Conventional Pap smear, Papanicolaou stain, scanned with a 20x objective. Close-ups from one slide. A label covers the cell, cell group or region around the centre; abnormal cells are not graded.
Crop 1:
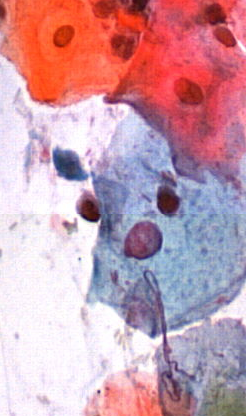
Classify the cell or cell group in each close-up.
Interpretation: no epithelial abnormality (NILM).
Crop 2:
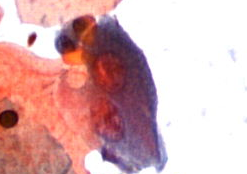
Seen here: abnormal epithelial cells.
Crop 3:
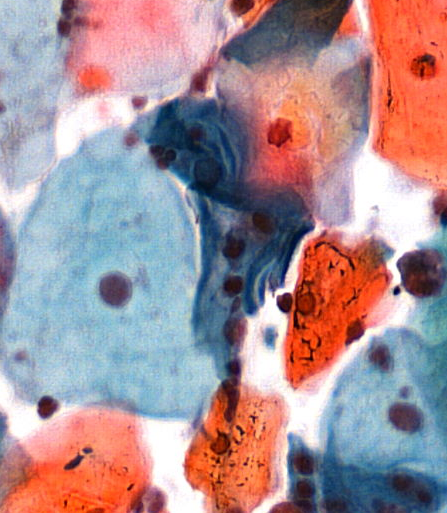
No epithelial abnormality (NILM).
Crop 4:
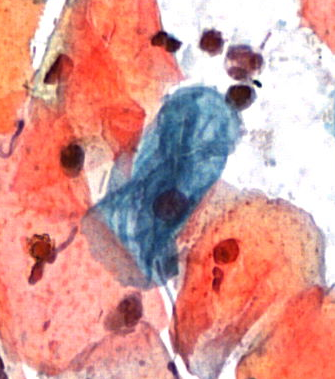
Interpretation: no epithelial abnormality (NILM).
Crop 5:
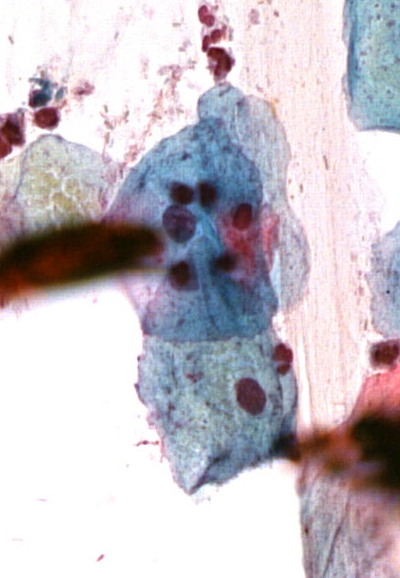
Interpretation: no epithelial abnormality (NILM).
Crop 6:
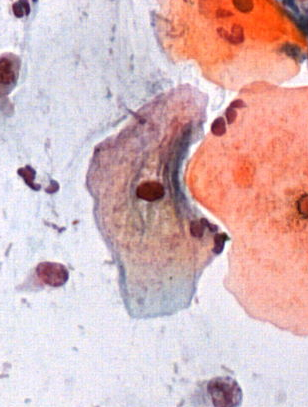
Interpretation: no epithelial abnormality (NILM).